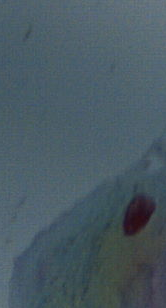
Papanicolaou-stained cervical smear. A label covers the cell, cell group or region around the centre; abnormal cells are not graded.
Read as not suitable for evaluation.